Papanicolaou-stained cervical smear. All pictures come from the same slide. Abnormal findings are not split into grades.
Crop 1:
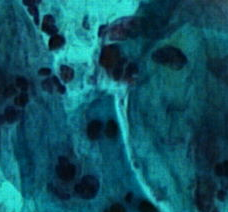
Seen here: normal cells (NILM).
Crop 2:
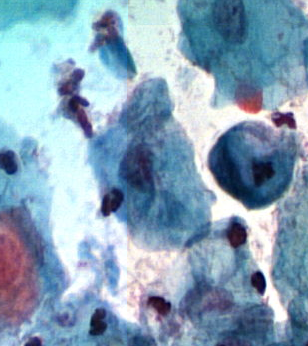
Classified as normal cells (NILM).
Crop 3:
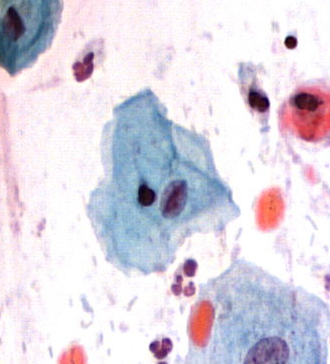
Read as normal cells (NILM).
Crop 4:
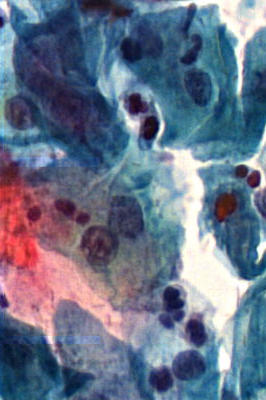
Interpretation: epithelial cell abnormality.
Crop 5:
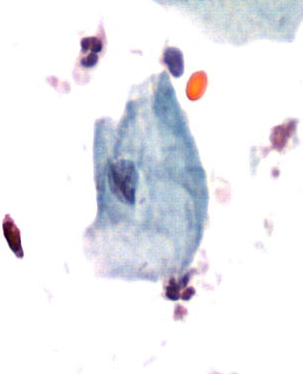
Normal cells (NILM).
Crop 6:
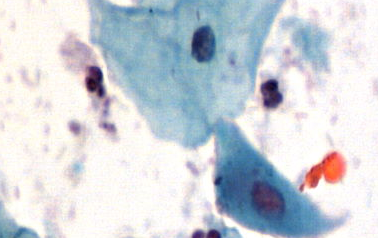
Seen here: normal cells (NILM).